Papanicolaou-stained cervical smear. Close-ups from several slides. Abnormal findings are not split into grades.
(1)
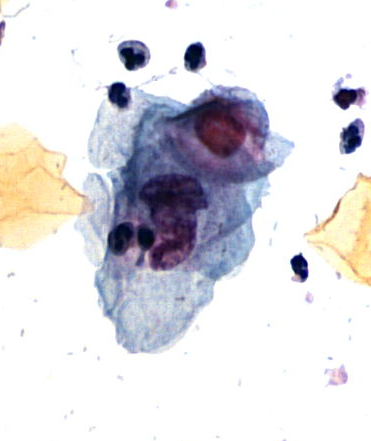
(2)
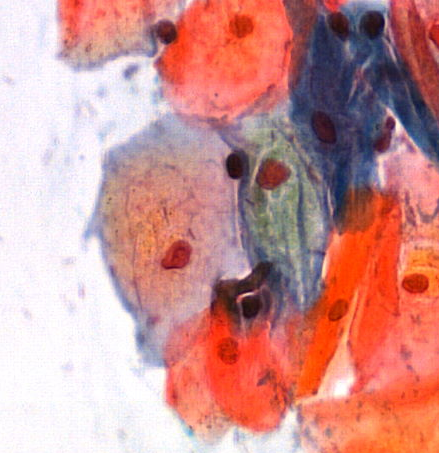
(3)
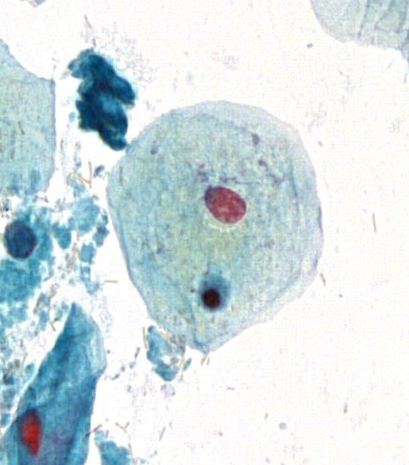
Image 1: abnormal epithelial cells
Image 2: normal, NILM
Image 3: normal, NILM